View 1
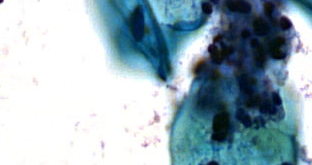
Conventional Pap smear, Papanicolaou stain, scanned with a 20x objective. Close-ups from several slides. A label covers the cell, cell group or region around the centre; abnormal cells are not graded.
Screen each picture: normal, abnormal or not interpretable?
Interpretation: not suitable for evaluation.
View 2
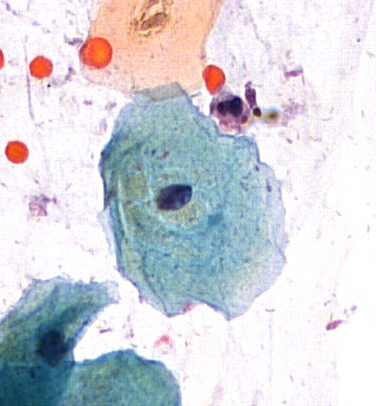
Read as normal, NILM.
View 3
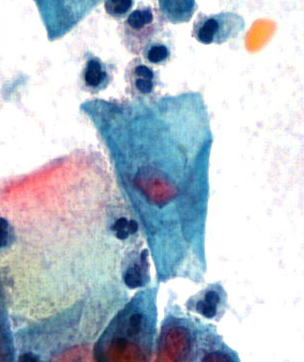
Interpretation: normal, NILM.
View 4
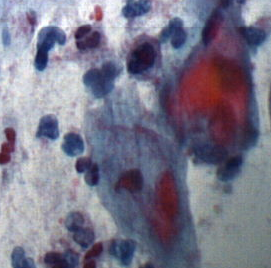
Classified as abnormal cells (epithelial cell abnormality).
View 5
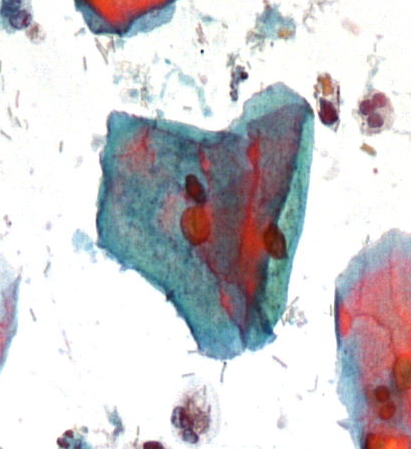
Classified as normal, NILM.
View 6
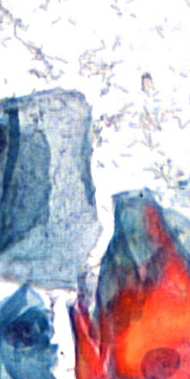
Not suitable for evaluation.